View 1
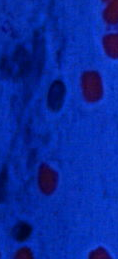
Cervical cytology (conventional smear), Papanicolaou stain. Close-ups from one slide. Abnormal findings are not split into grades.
Screening result: not interpretable
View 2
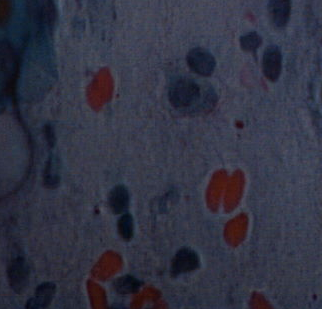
Screening result: not interpretable
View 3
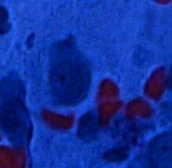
Screening result: not interpretable
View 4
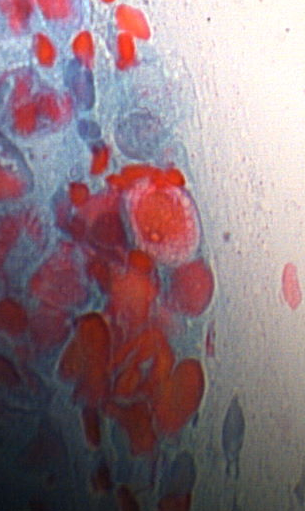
Screening result: no epithelial abnormality (NILM)